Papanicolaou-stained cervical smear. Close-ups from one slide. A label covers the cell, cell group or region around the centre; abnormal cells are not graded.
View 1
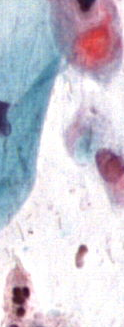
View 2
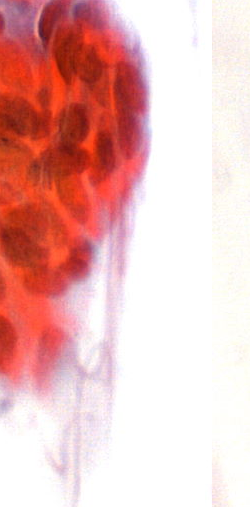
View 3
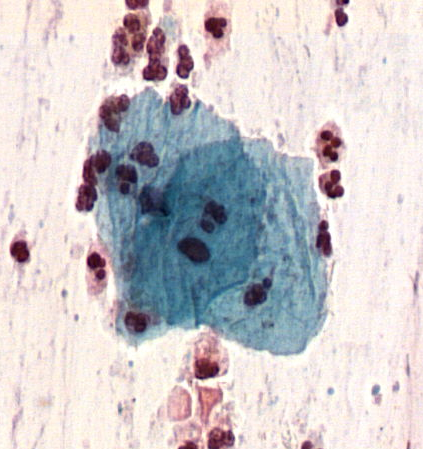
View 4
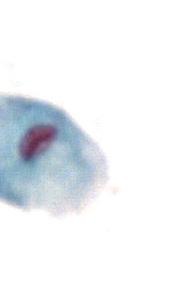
View 1: normal, NILM
View 2: abnormal cells (epithelial cell abnormality)
View 3: normal, NILM
View 4: normal, NILM